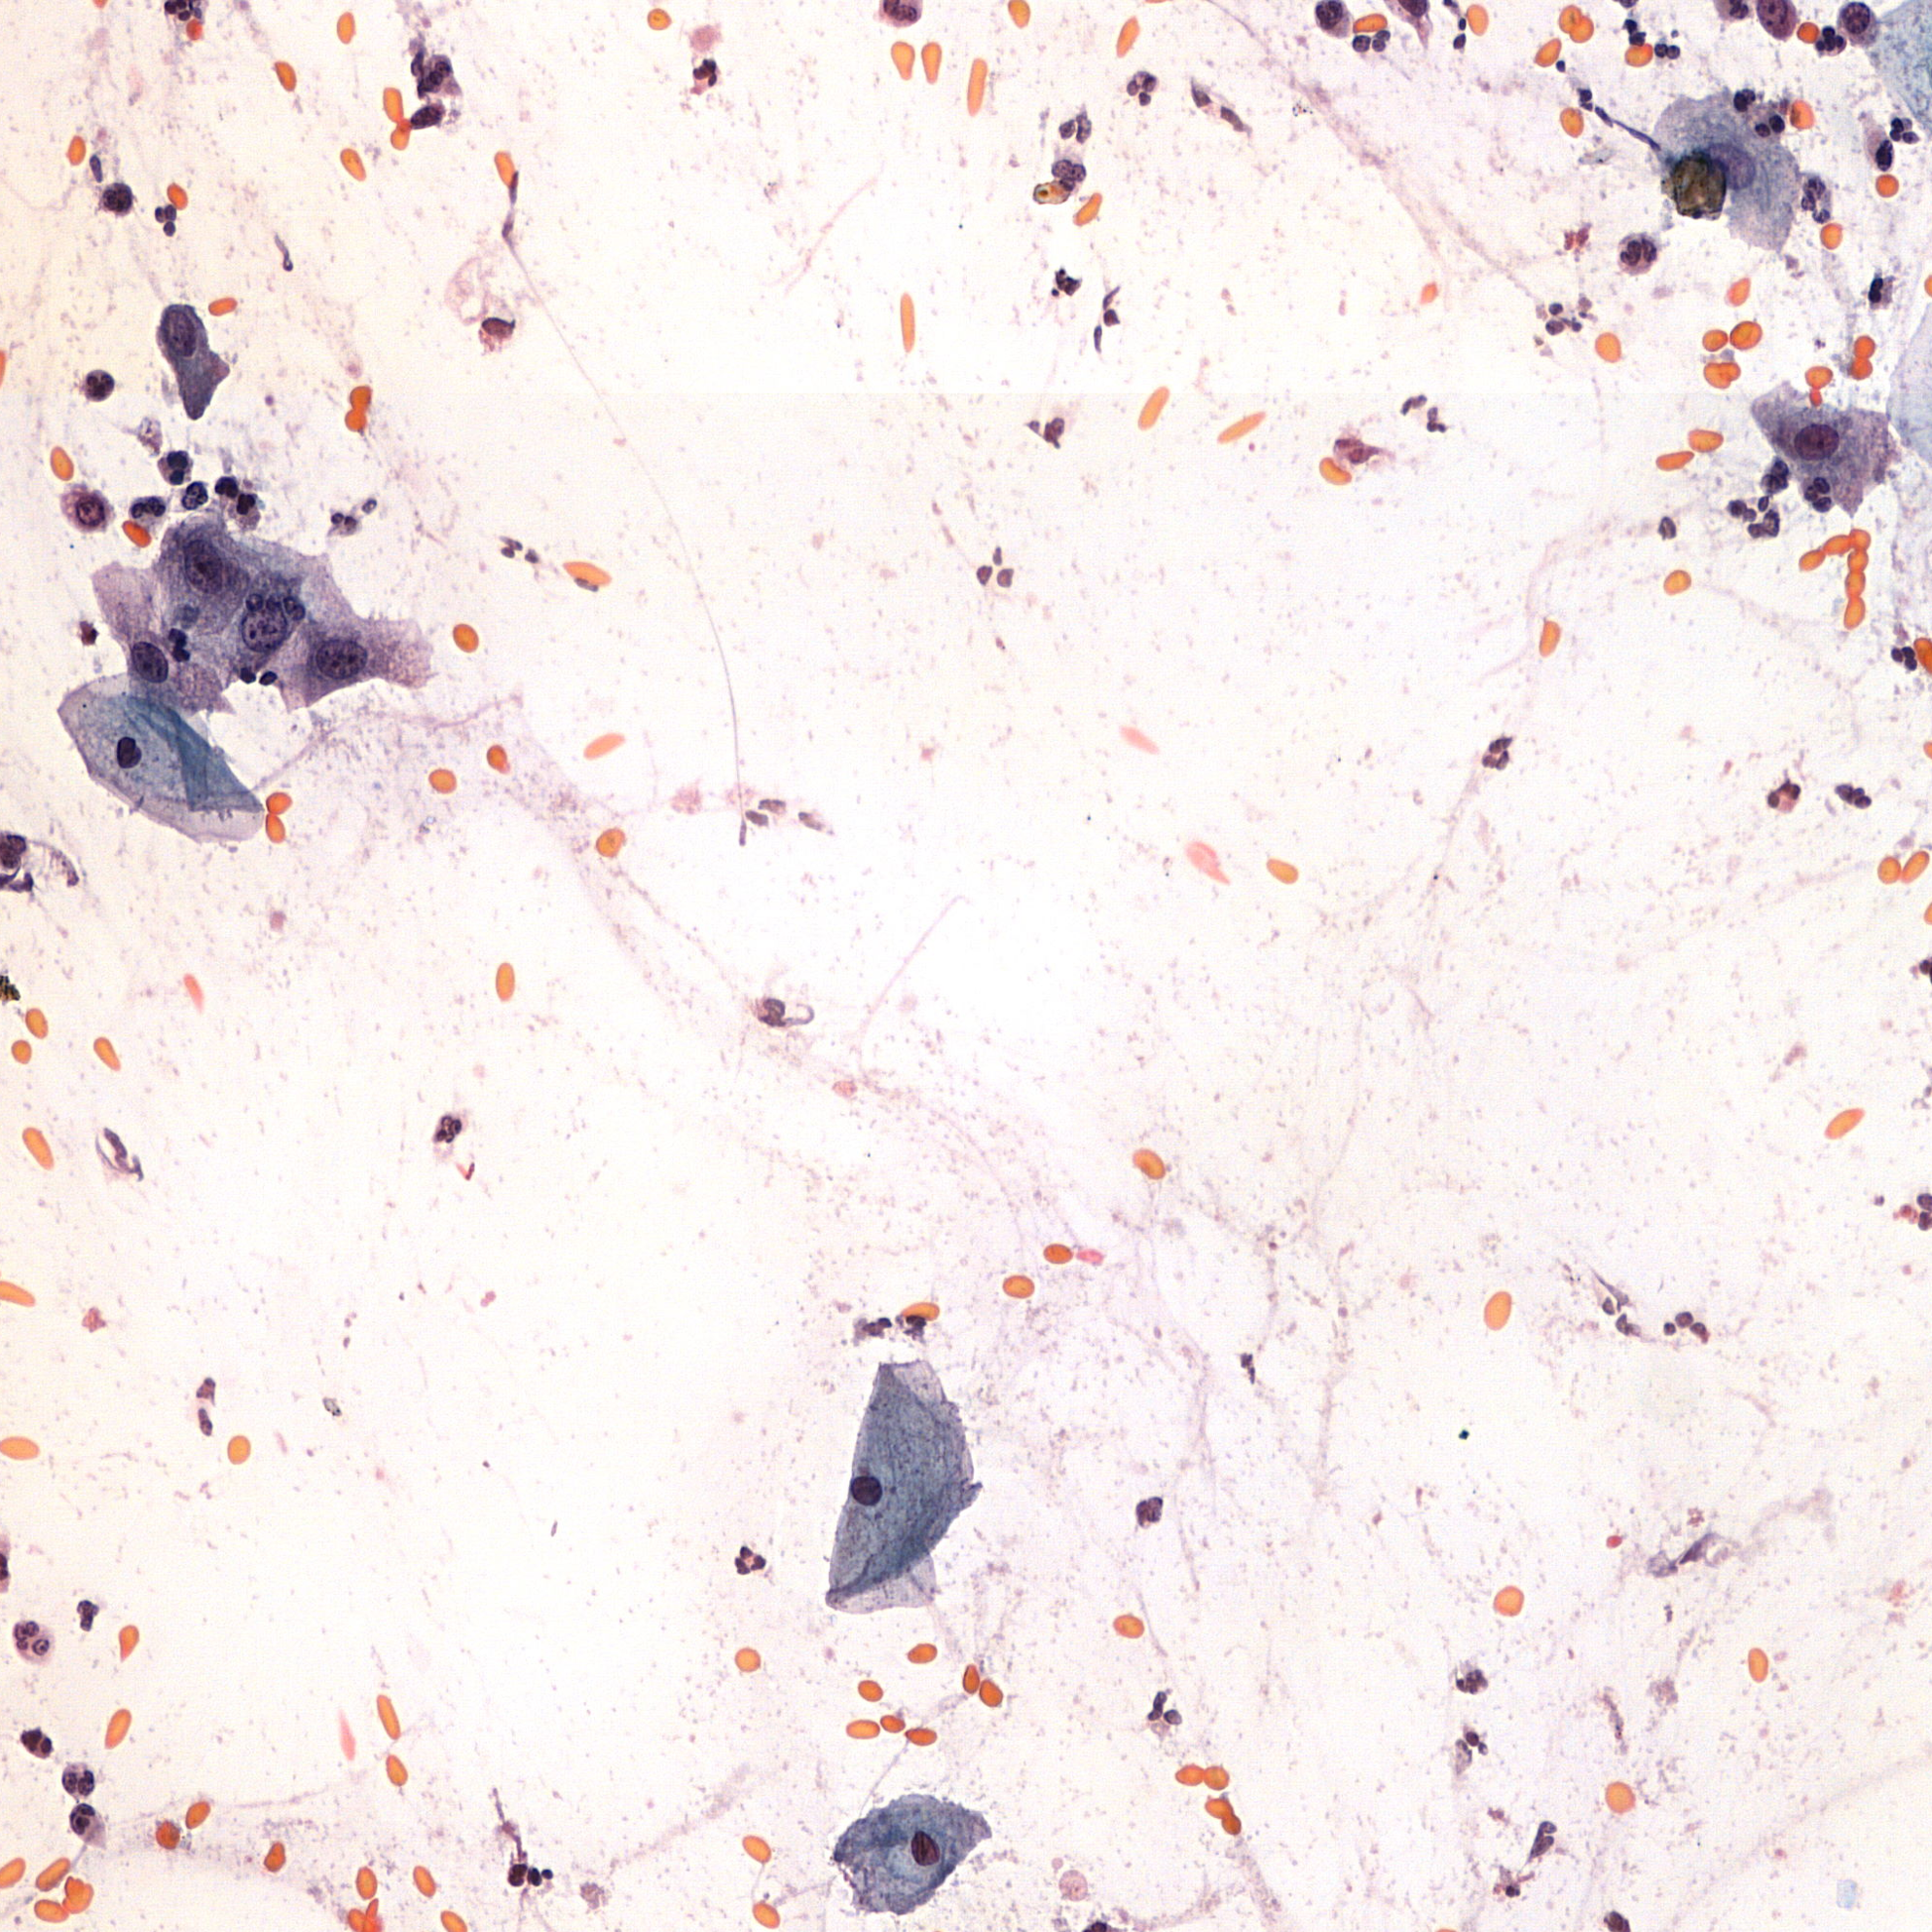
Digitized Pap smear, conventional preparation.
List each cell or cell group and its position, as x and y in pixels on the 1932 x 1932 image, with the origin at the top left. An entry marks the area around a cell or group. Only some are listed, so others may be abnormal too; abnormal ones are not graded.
- x=1838, y=455: abnormal epithelial cells
- x=304, y=657: abnormal epithelial cells
- x=897, y=1514: normal cells (NILM)
- x=905, y=1871: normal cells (NILM)